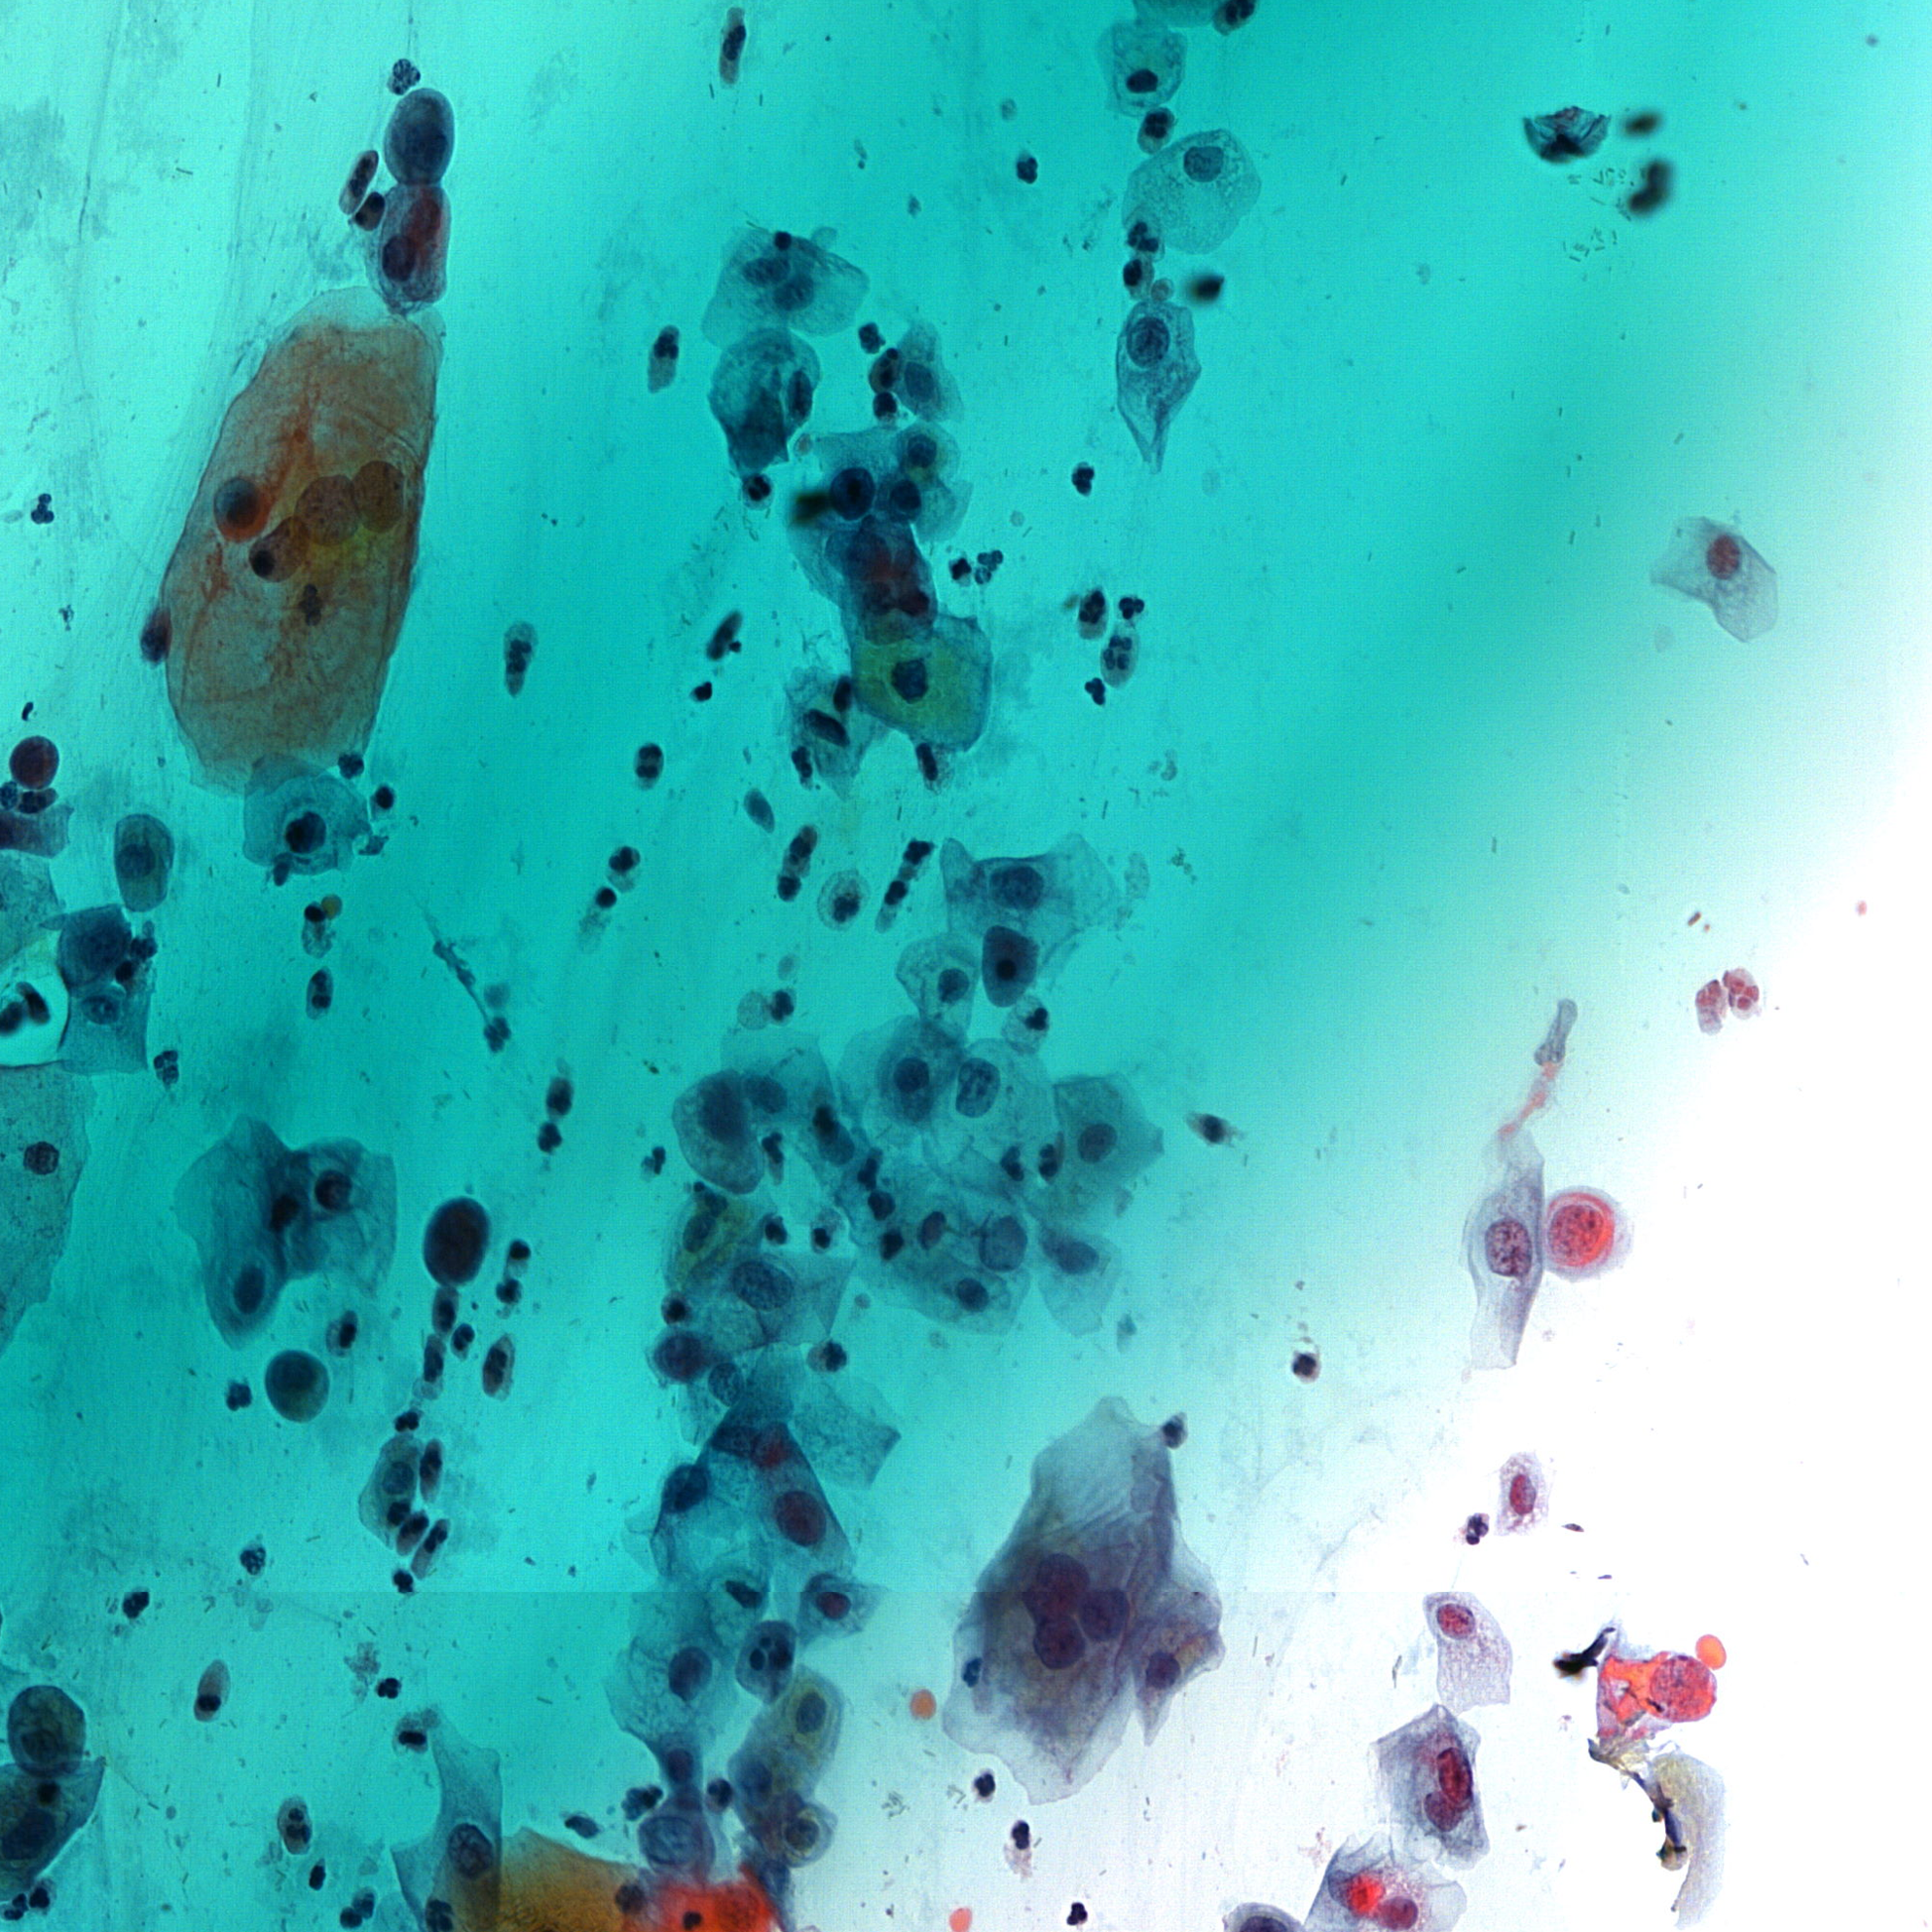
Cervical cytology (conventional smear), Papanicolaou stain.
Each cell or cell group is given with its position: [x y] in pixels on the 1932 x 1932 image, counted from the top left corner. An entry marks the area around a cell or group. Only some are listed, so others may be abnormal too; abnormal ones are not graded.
- [1122 272]: normal, NILM
- [402 279]: abnormal epithelial cells
- [1074 482]: not interpretable
- [720 651]: not interpretable
- [934 761]: not interpretable
- [802 764]: abnormal epithelial cells
- [361 791]: not interpretable
- [318 994]: not interpretable
- [777 1007]: not interpretable
- [873 1239]: normal, NILM
- [653 1326]: abnormal epithelial cells
- [836 1347]: abnormal epithelial cells
- [225 1698]: not interpretable